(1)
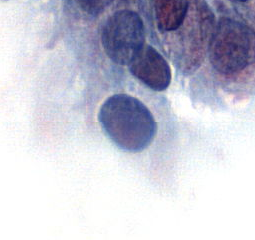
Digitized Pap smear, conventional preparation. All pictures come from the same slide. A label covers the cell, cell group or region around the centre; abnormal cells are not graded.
Classified as abnormal epithelial cells.
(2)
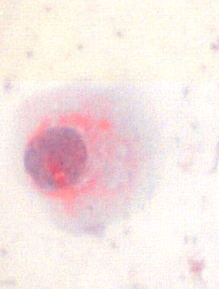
No epithelial abnormality (NILM).
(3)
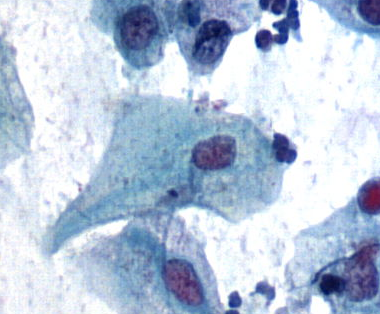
Seen here: abnormal epithelial cells.
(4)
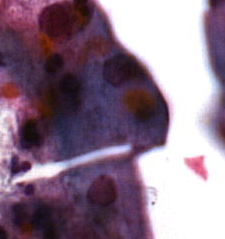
Classified as no epithelial abnormality (NILM).
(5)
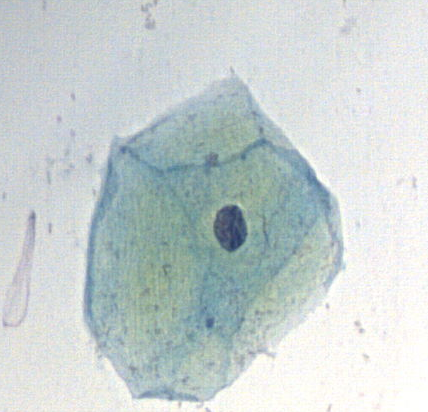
No epithelial abnormality (NILM).